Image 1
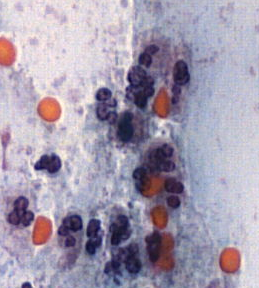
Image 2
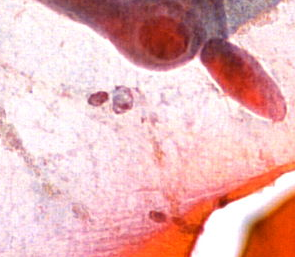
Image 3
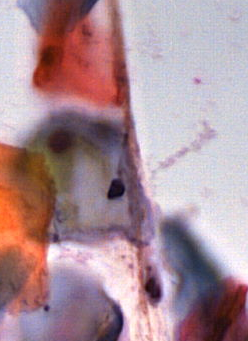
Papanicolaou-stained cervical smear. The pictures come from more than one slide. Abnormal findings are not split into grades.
Image 1: unsuitable for assessment
Image 2: abnormal cells (epithelial cell abnormality)
Image 3: unsuitable for assessment